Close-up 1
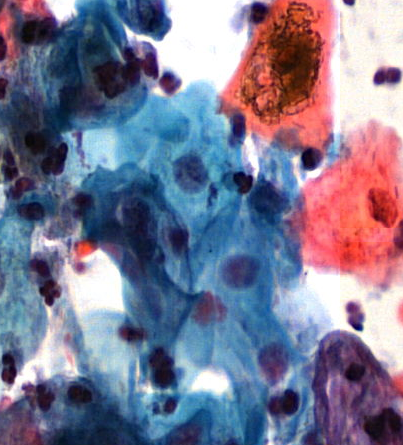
Papanicolaou-stained cervical smear.
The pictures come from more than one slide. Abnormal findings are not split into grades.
Read as no epithelial abnormality (NILM).
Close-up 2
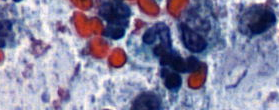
Read as unsuitable for assessment.
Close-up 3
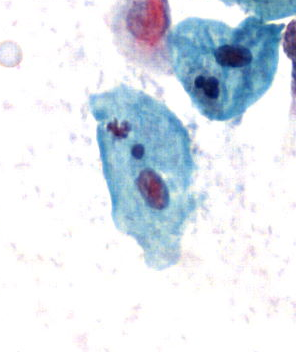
Classified as abnormal epithelial cells.
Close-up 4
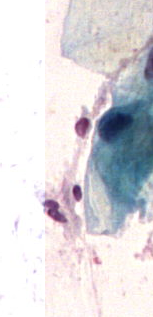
Seen here: no epithelial abnormality (NILM).
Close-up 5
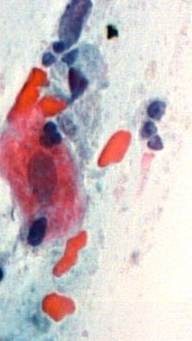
Seen here: abnormal epithelial cells.